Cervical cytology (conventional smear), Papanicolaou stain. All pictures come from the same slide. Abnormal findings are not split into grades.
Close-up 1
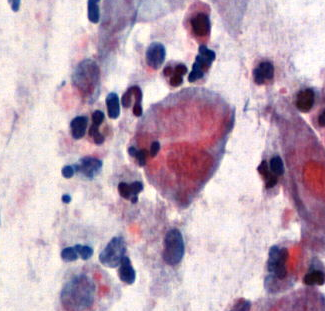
Interpretation: abnormal epithelial cells.
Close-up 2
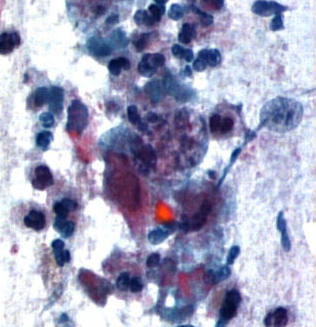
Seen here: not interpretable.
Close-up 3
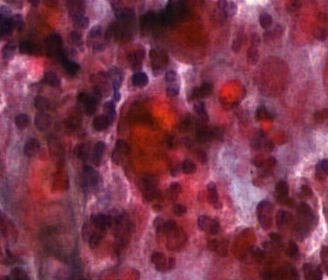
Classified as not interpretable.
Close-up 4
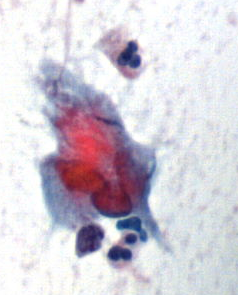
Seen here: not interpretable.